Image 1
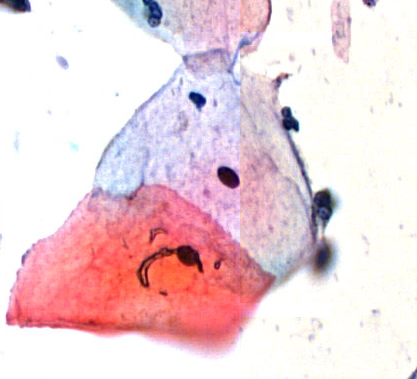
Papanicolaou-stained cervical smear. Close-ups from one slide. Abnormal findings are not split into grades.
Classified as negative for intraepithelial lesion or malignancy (NILM).
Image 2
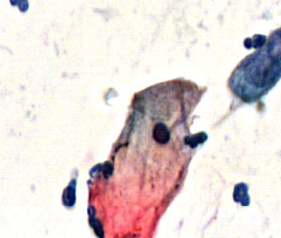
Interpretation: negative for intraepithelial lesion or malignancy (NILM).
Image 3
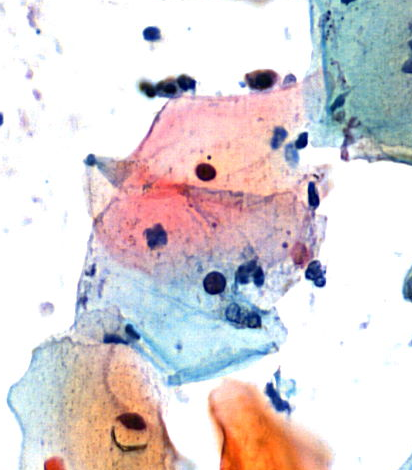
Negative for intraepithelial lesion or malignancy (NILM).
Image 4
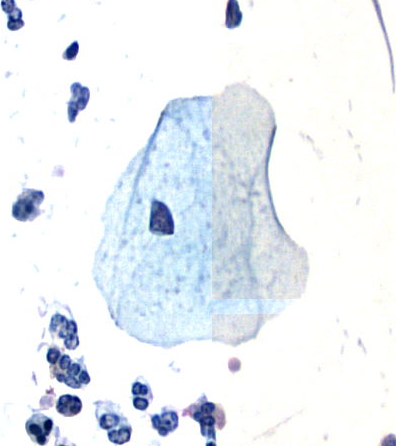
Classified as negative for intraepithelial lesion or malignancy (NILM).
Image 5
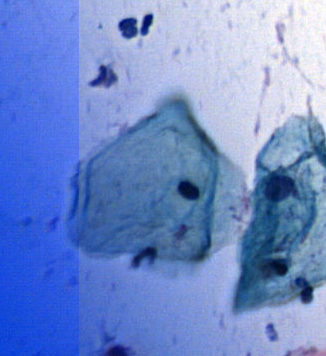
Seen here: negative for intraepithelial lesion or malignancy (NILM).
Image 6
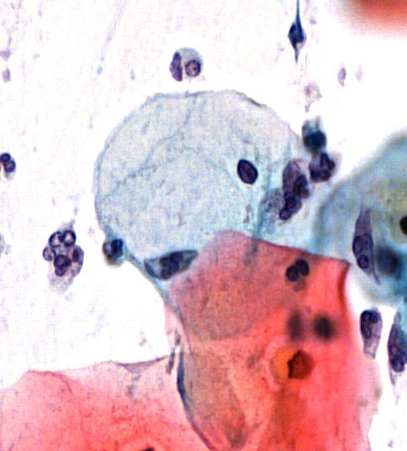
Classified as negative for intraepithelial lesion or malignancy (NILM).